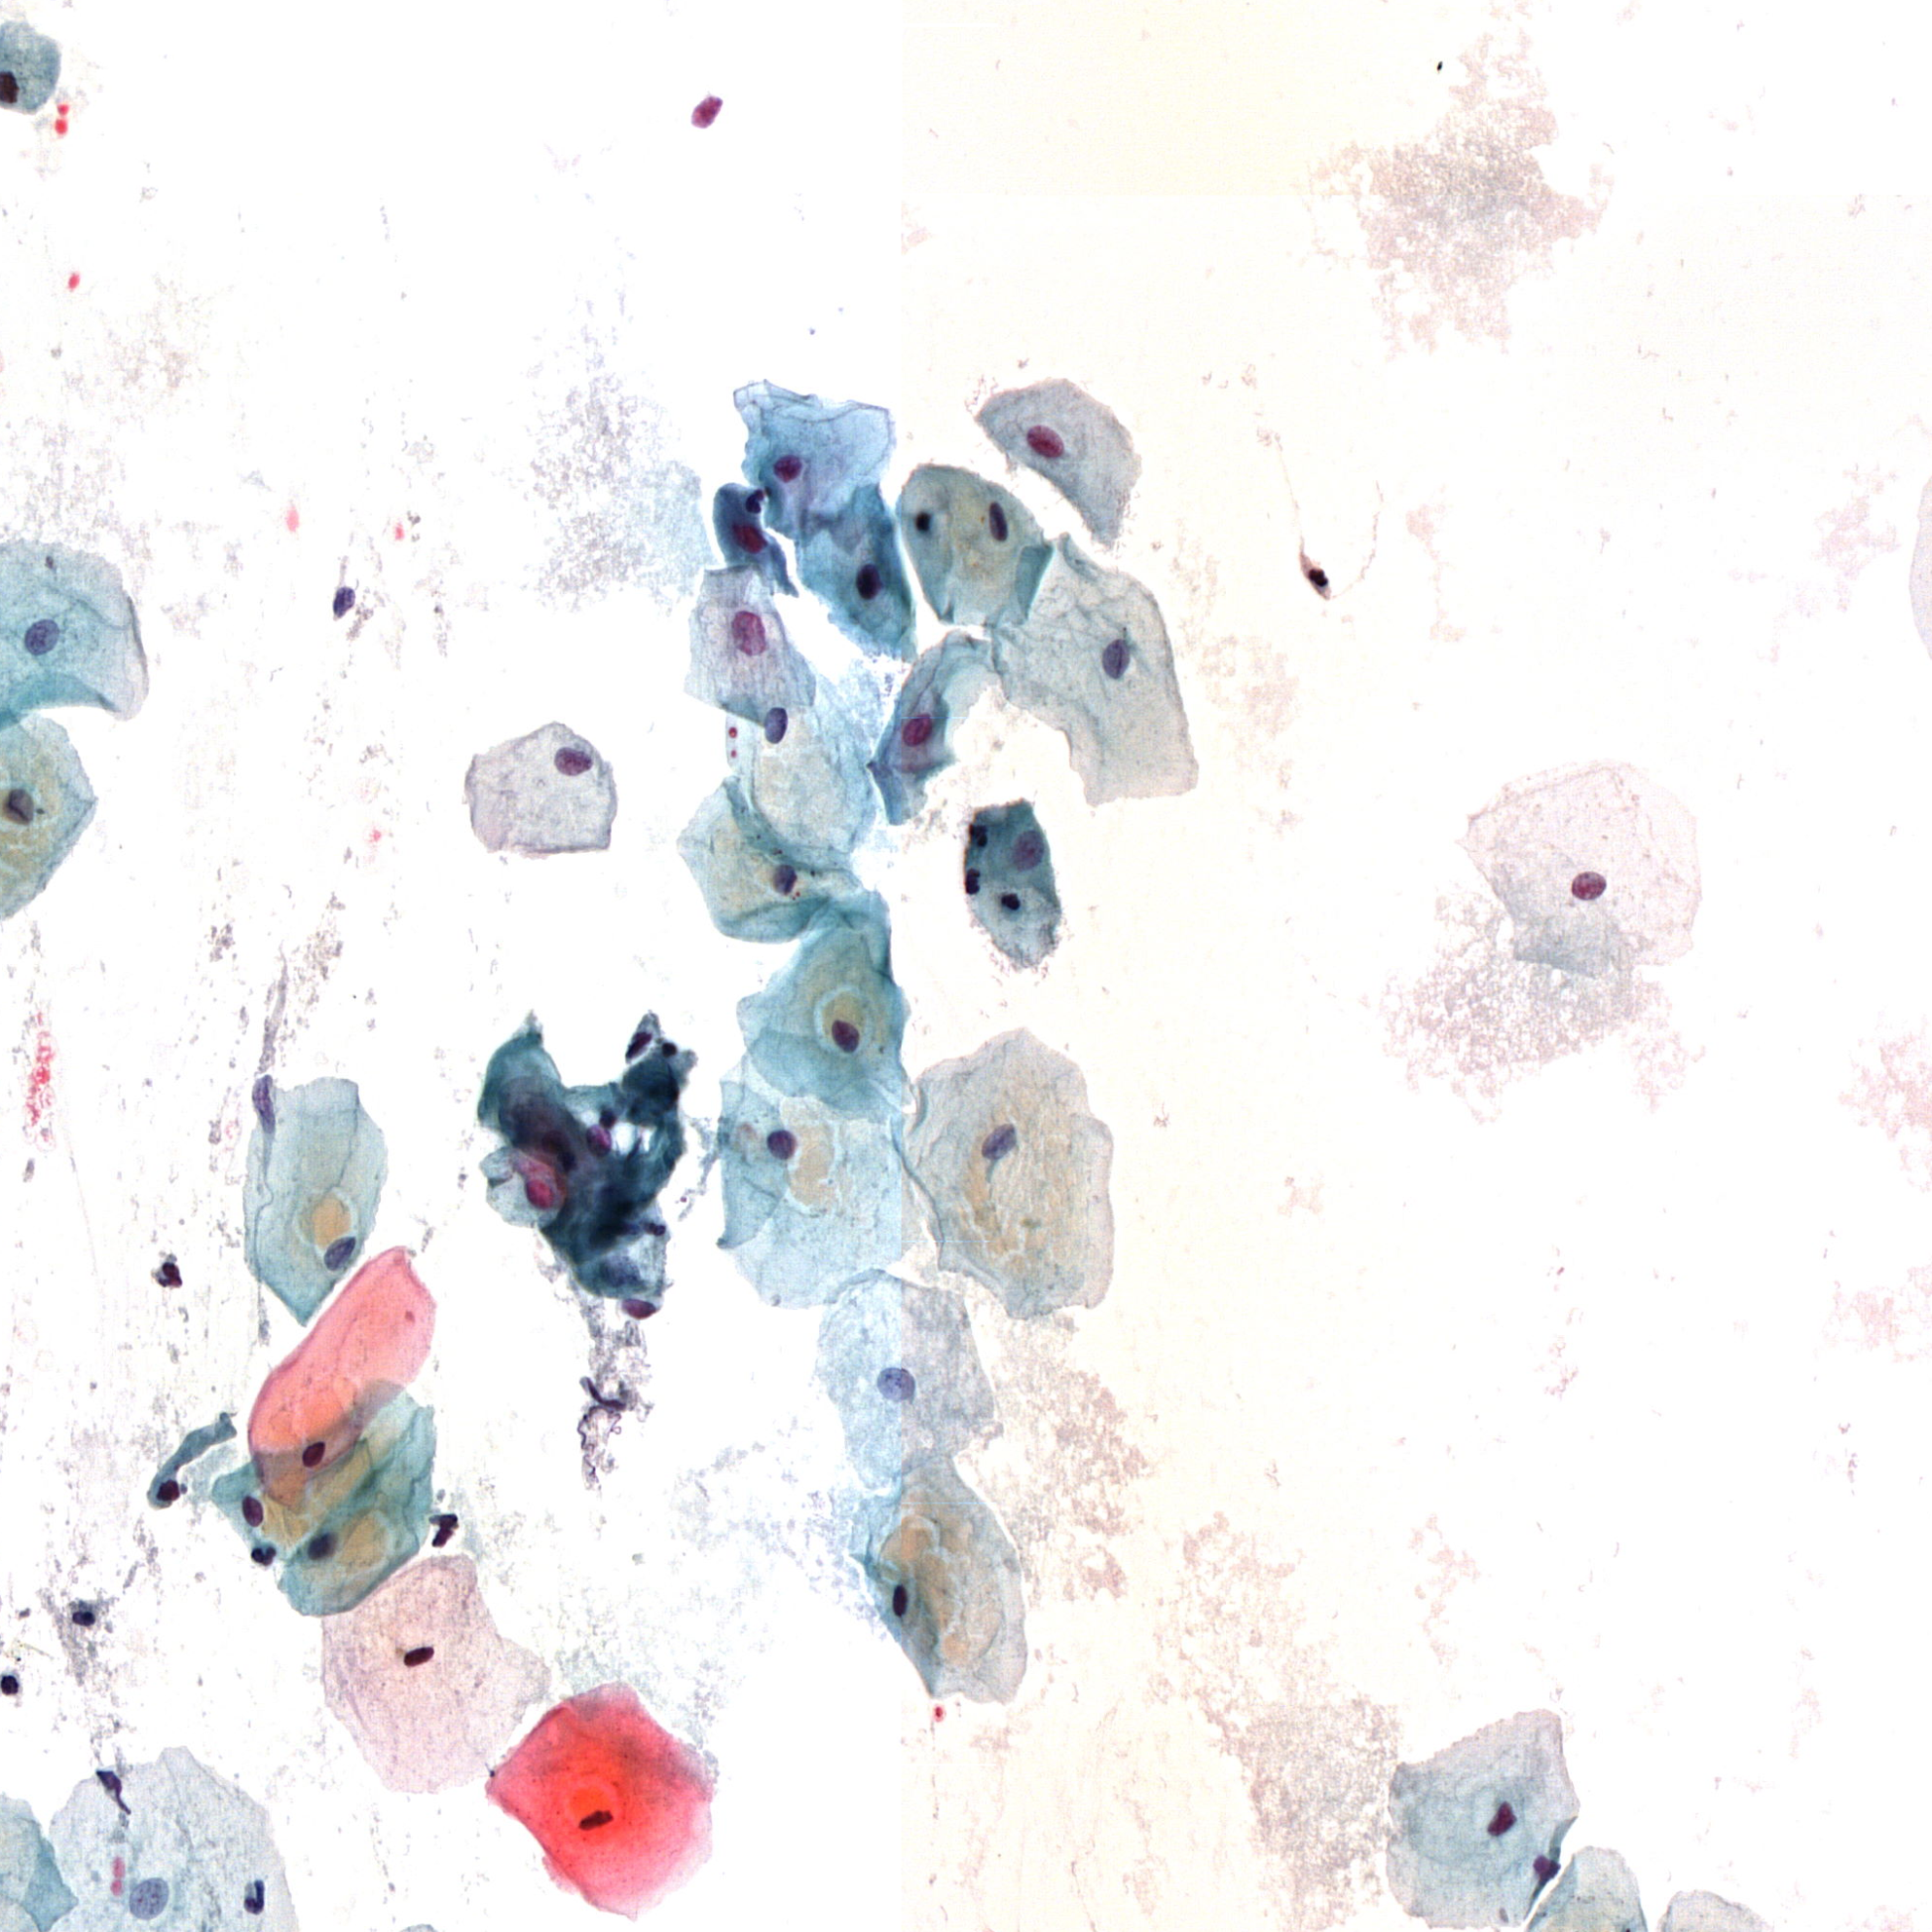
Cervical cytology (conventional smear), Papanicolaou stain.
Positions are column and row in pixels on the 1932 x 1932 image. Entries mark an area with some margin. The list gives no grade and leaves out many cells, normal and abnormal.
1. Normal cells (NILM): column 1062, row 460
2. Normal cells (NILM): column 73, row 726
3. Normal cells (NILM): column 541, row 793
4. Normal cells (NILM): column 1012, row 885
5. Normal cells (NILM): column 625, row 1773
6. Normal cells (NILM): column 1483, row 1797